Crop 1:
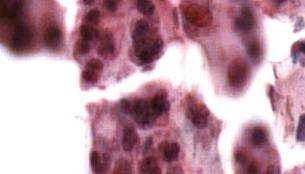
Papanicolaou-stained cervical smear.
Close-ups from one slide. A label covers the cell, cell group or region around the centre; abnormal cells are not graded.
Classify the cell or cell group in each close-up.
Interpretation: not interpretable.
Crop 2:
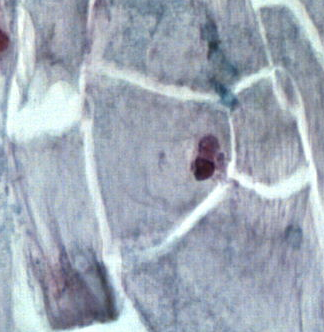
Read as not interpretable.